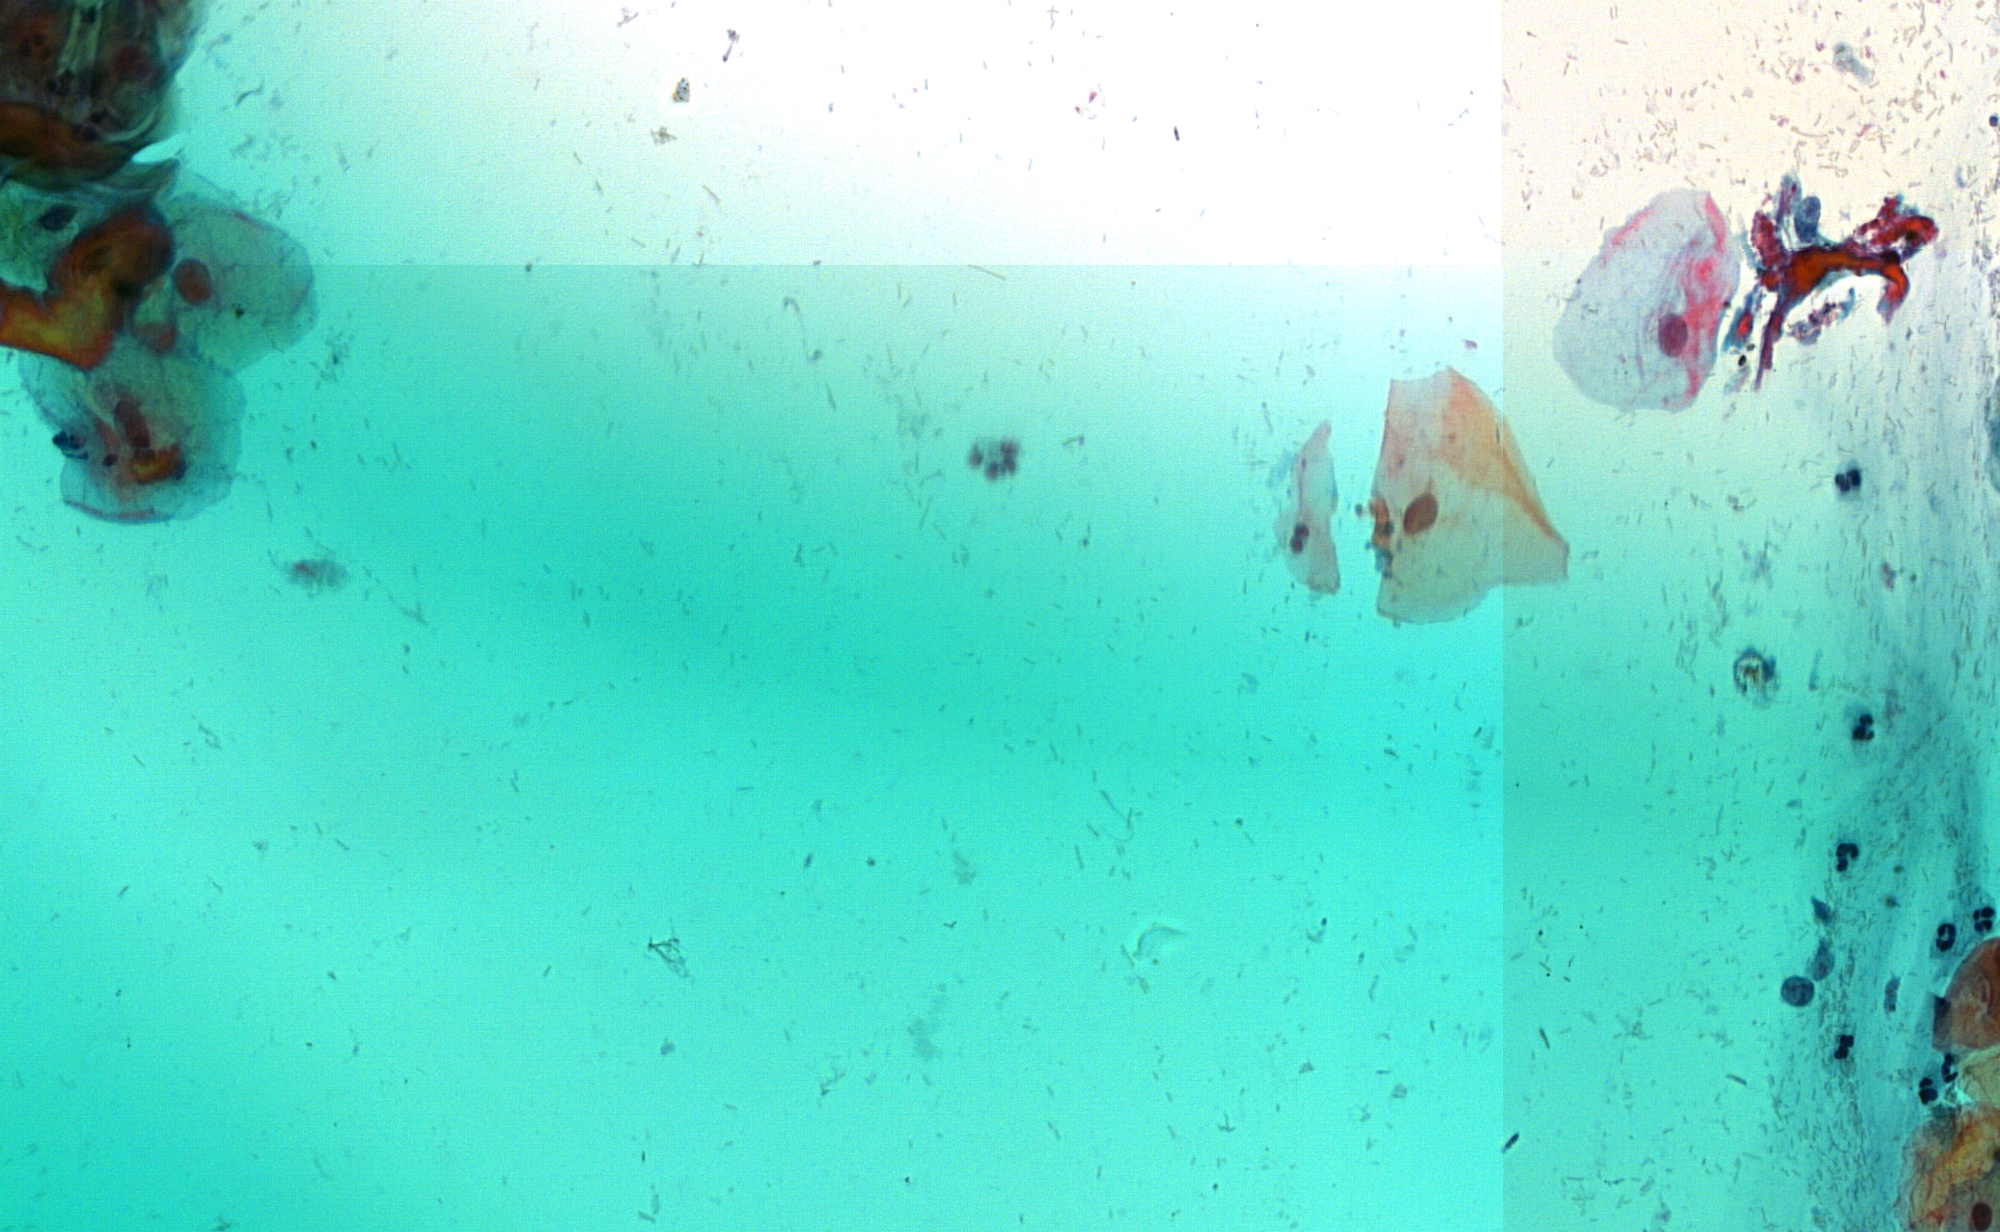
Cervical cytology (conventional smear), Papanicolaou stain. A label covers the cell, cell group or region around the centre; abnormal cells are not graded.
Classified as not interpretable.